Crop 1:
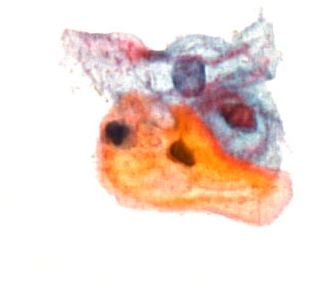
Cervical cytology (conventional smear), Papanicolaou stain.
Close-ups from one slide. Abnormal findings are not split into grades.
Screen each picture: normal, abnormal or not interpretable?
Read as epithelial cell abnormality.
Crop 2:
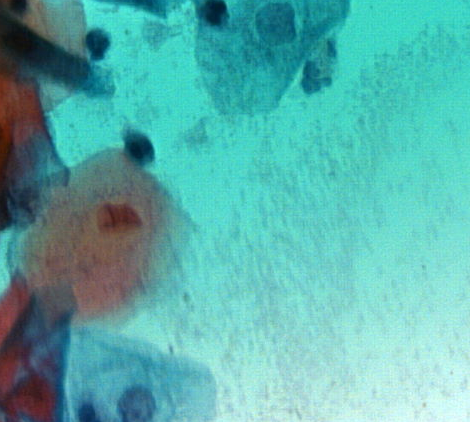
Classified as normal, NILM.
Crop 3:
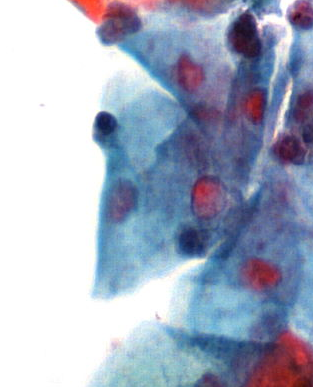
Classified as normal, NILM.
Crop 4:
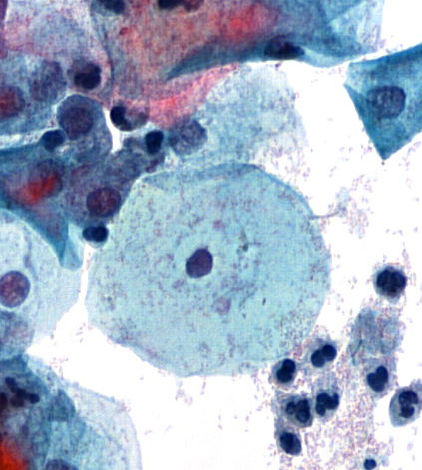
Classified as epithelial cell abnormality.
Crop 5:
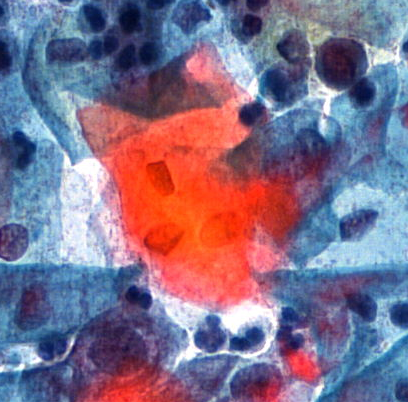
Seen here: epithelial cell abnormality.